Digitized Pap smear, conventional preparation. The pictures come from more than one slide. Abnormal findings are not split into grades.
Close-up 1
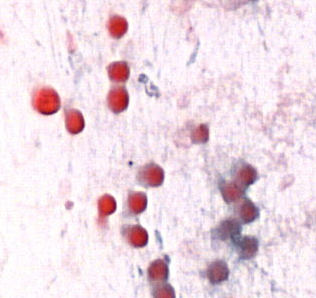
Screening result: not interpretable
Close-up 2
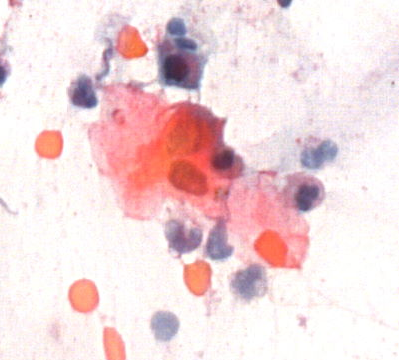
Screening result: abnormal epithelial cells
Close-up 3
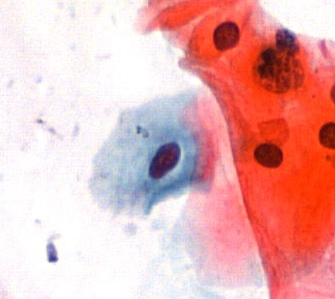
Screening result: no epithelial abnormality (NILM)
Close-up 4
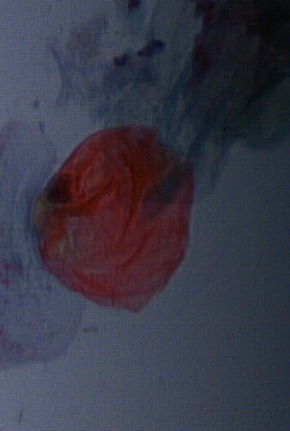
Screening result: not interpretable
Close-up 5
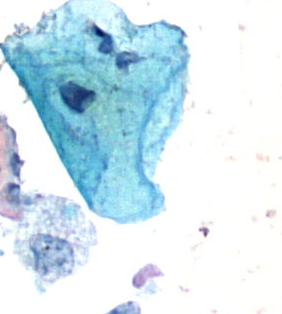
Screening result: no epithelial abnormality (NILM)